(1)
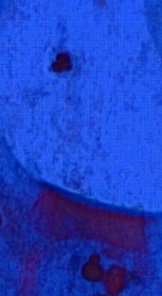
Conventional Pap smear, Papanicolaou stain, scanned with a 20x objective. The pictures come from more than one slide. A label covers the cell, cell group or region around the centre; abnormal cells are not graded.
Classified as not interpretable.
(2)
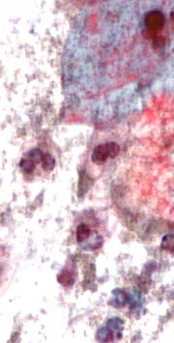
Not interpretable.
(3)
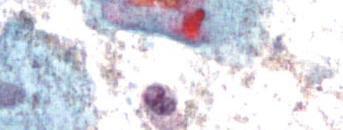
Read as not interpretable.